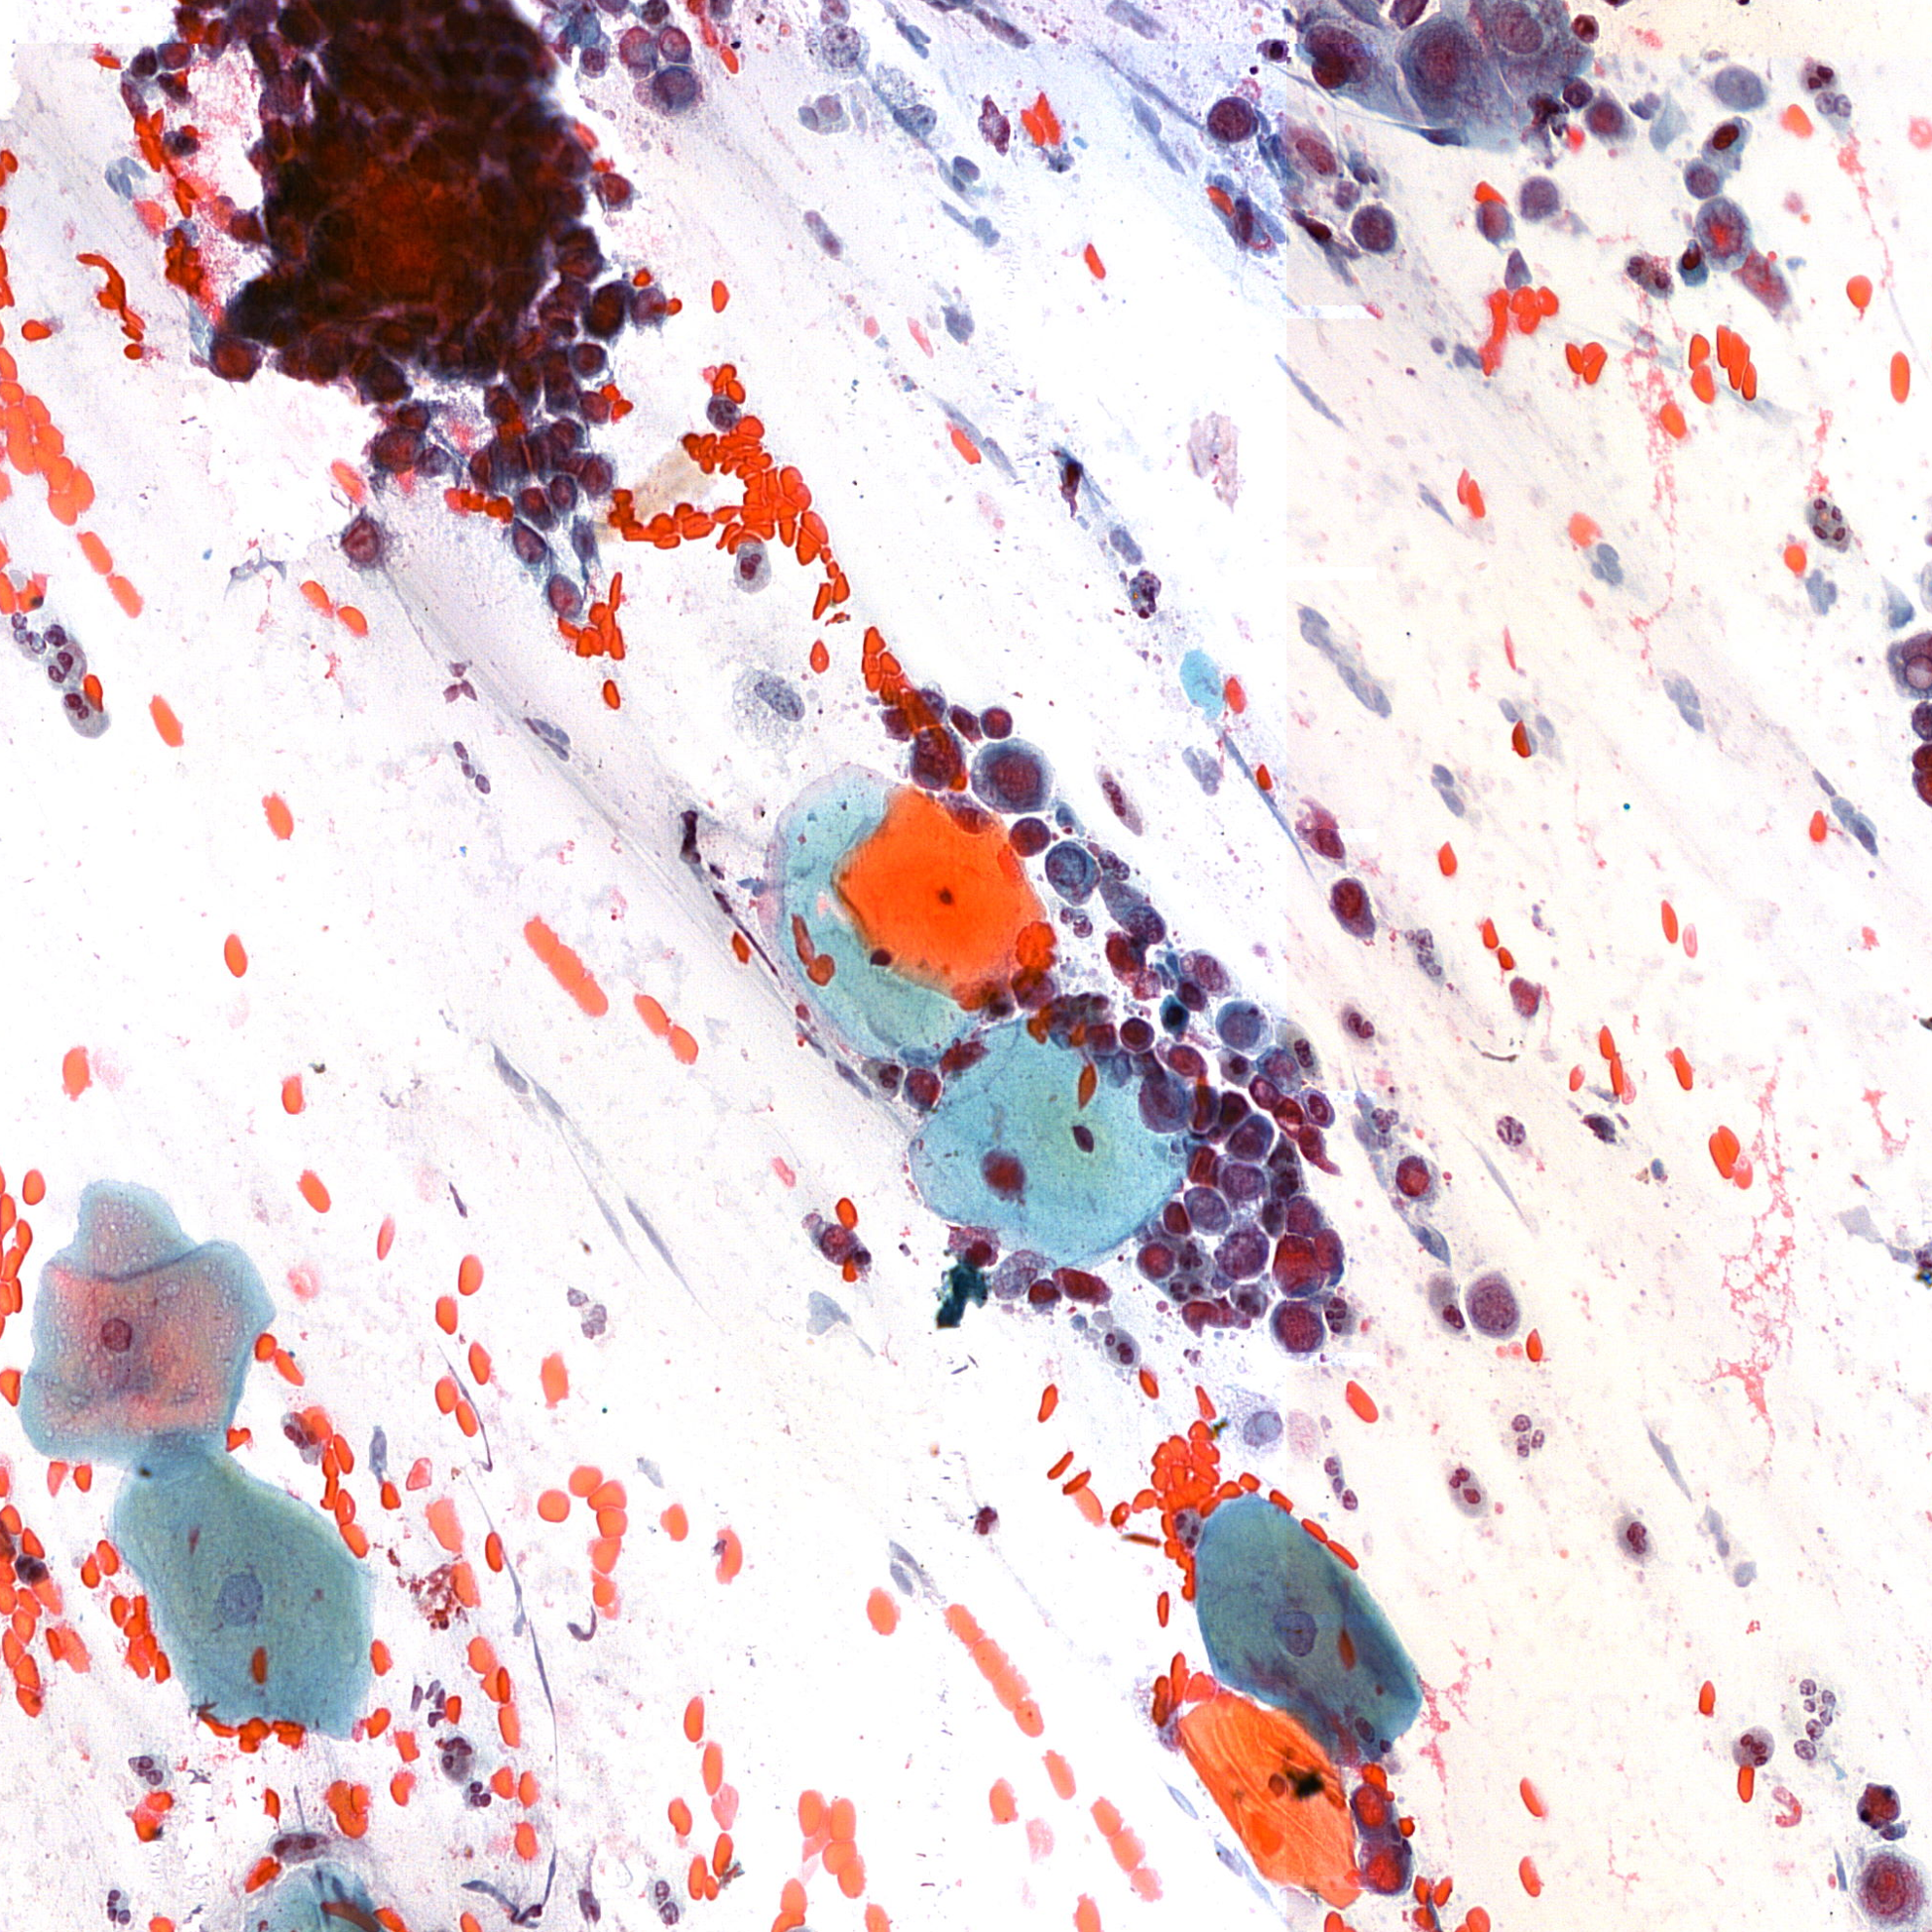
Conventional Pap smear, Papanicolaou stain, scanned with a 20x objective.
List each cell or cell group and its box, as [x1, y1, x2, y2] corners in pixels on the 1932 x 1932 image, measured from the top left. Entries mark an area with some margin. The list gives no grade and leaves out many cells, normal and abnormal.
Epithelial cell abnormality: [1353, 0, 1693, 222]; [134, 256, 367, 457]; [769, 715, 1161, 1100]; [826, 952, 1297, 1360]